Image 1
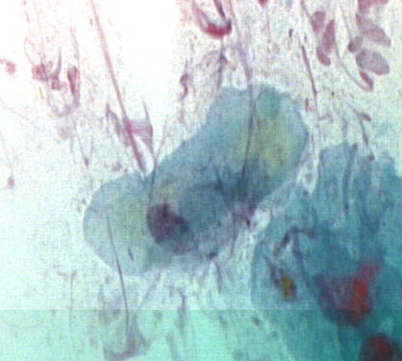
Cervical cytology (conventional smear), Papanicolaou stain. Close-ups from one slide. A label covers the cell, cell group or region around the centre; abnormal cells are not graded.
Screening result: epithelial cell abnormality
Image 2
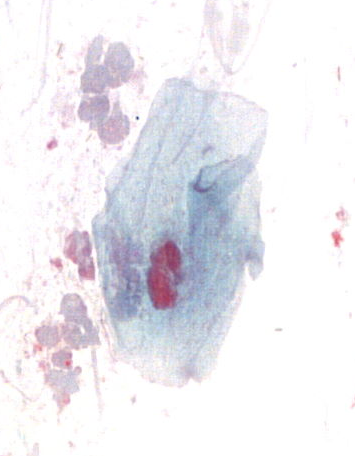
Screening result: epithelial cell abnormality
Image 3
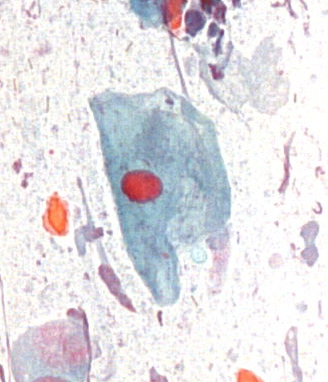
Screening result: no epithelial abnormality (NILM)
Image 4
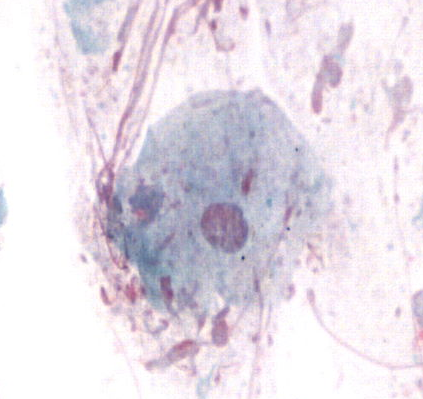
Screening result: no epithelial abnormality (NILM)